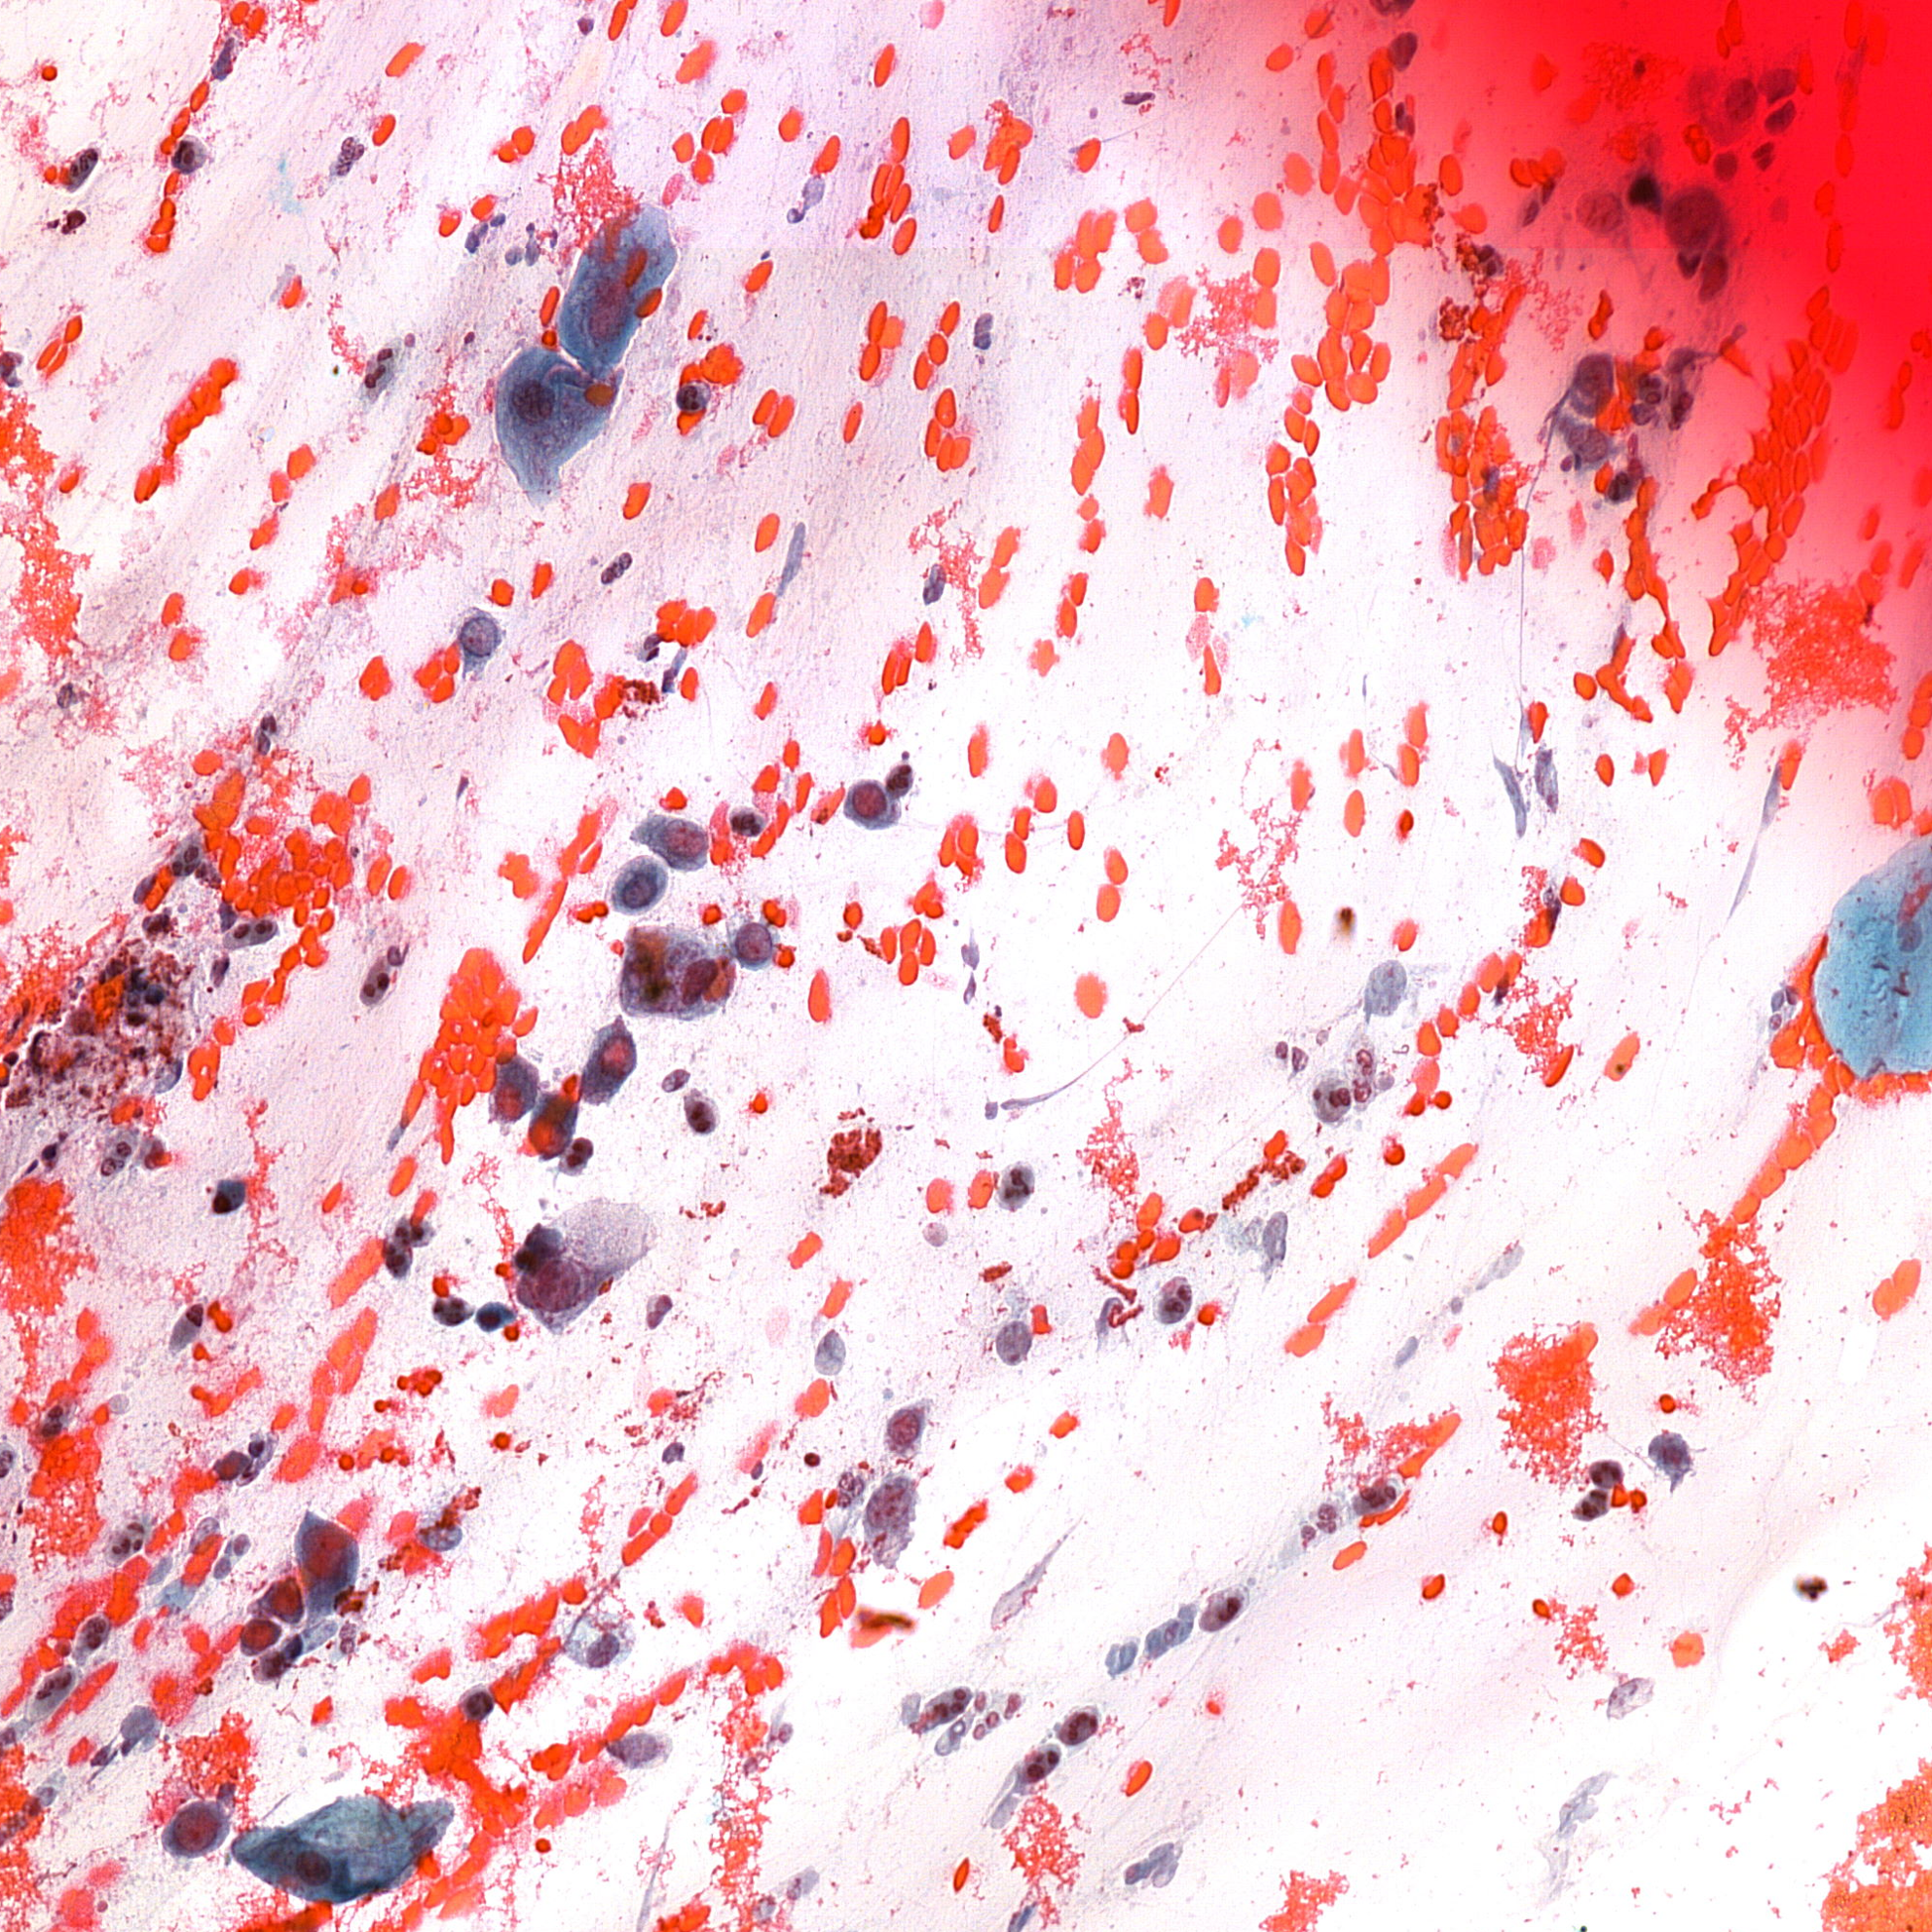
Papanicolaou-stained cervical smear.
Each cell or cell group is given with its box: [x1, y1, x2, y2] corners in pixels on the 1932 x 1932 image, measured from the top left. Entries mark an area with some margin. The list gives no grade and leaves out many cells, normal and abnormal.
Not interpretable at [0, 79, 214, 291]
Normal cells (NILM) at [321, 887, 635, 1209]
Abnormal cells (epithelial cell abnormality) at [412, 1106, 743, 1418]
Not interpretable at [1641, 1174, 1880, 1459]
Not interpretable at [0, 1072, 217, 1621]
Not interpretable at [1405, 1245, 1698, 1573]
Not interpretable at [1314, 1422, 1578, 1661]
Not interpretable at [1805, 1495, 1932, 1794]
Not interpretable at [0, 1619, 183, 1931]
Not interpretable at [1735, 1677, 1932, 1932]
Normal cells (NILM) at [223, 1776, 460, 1932]